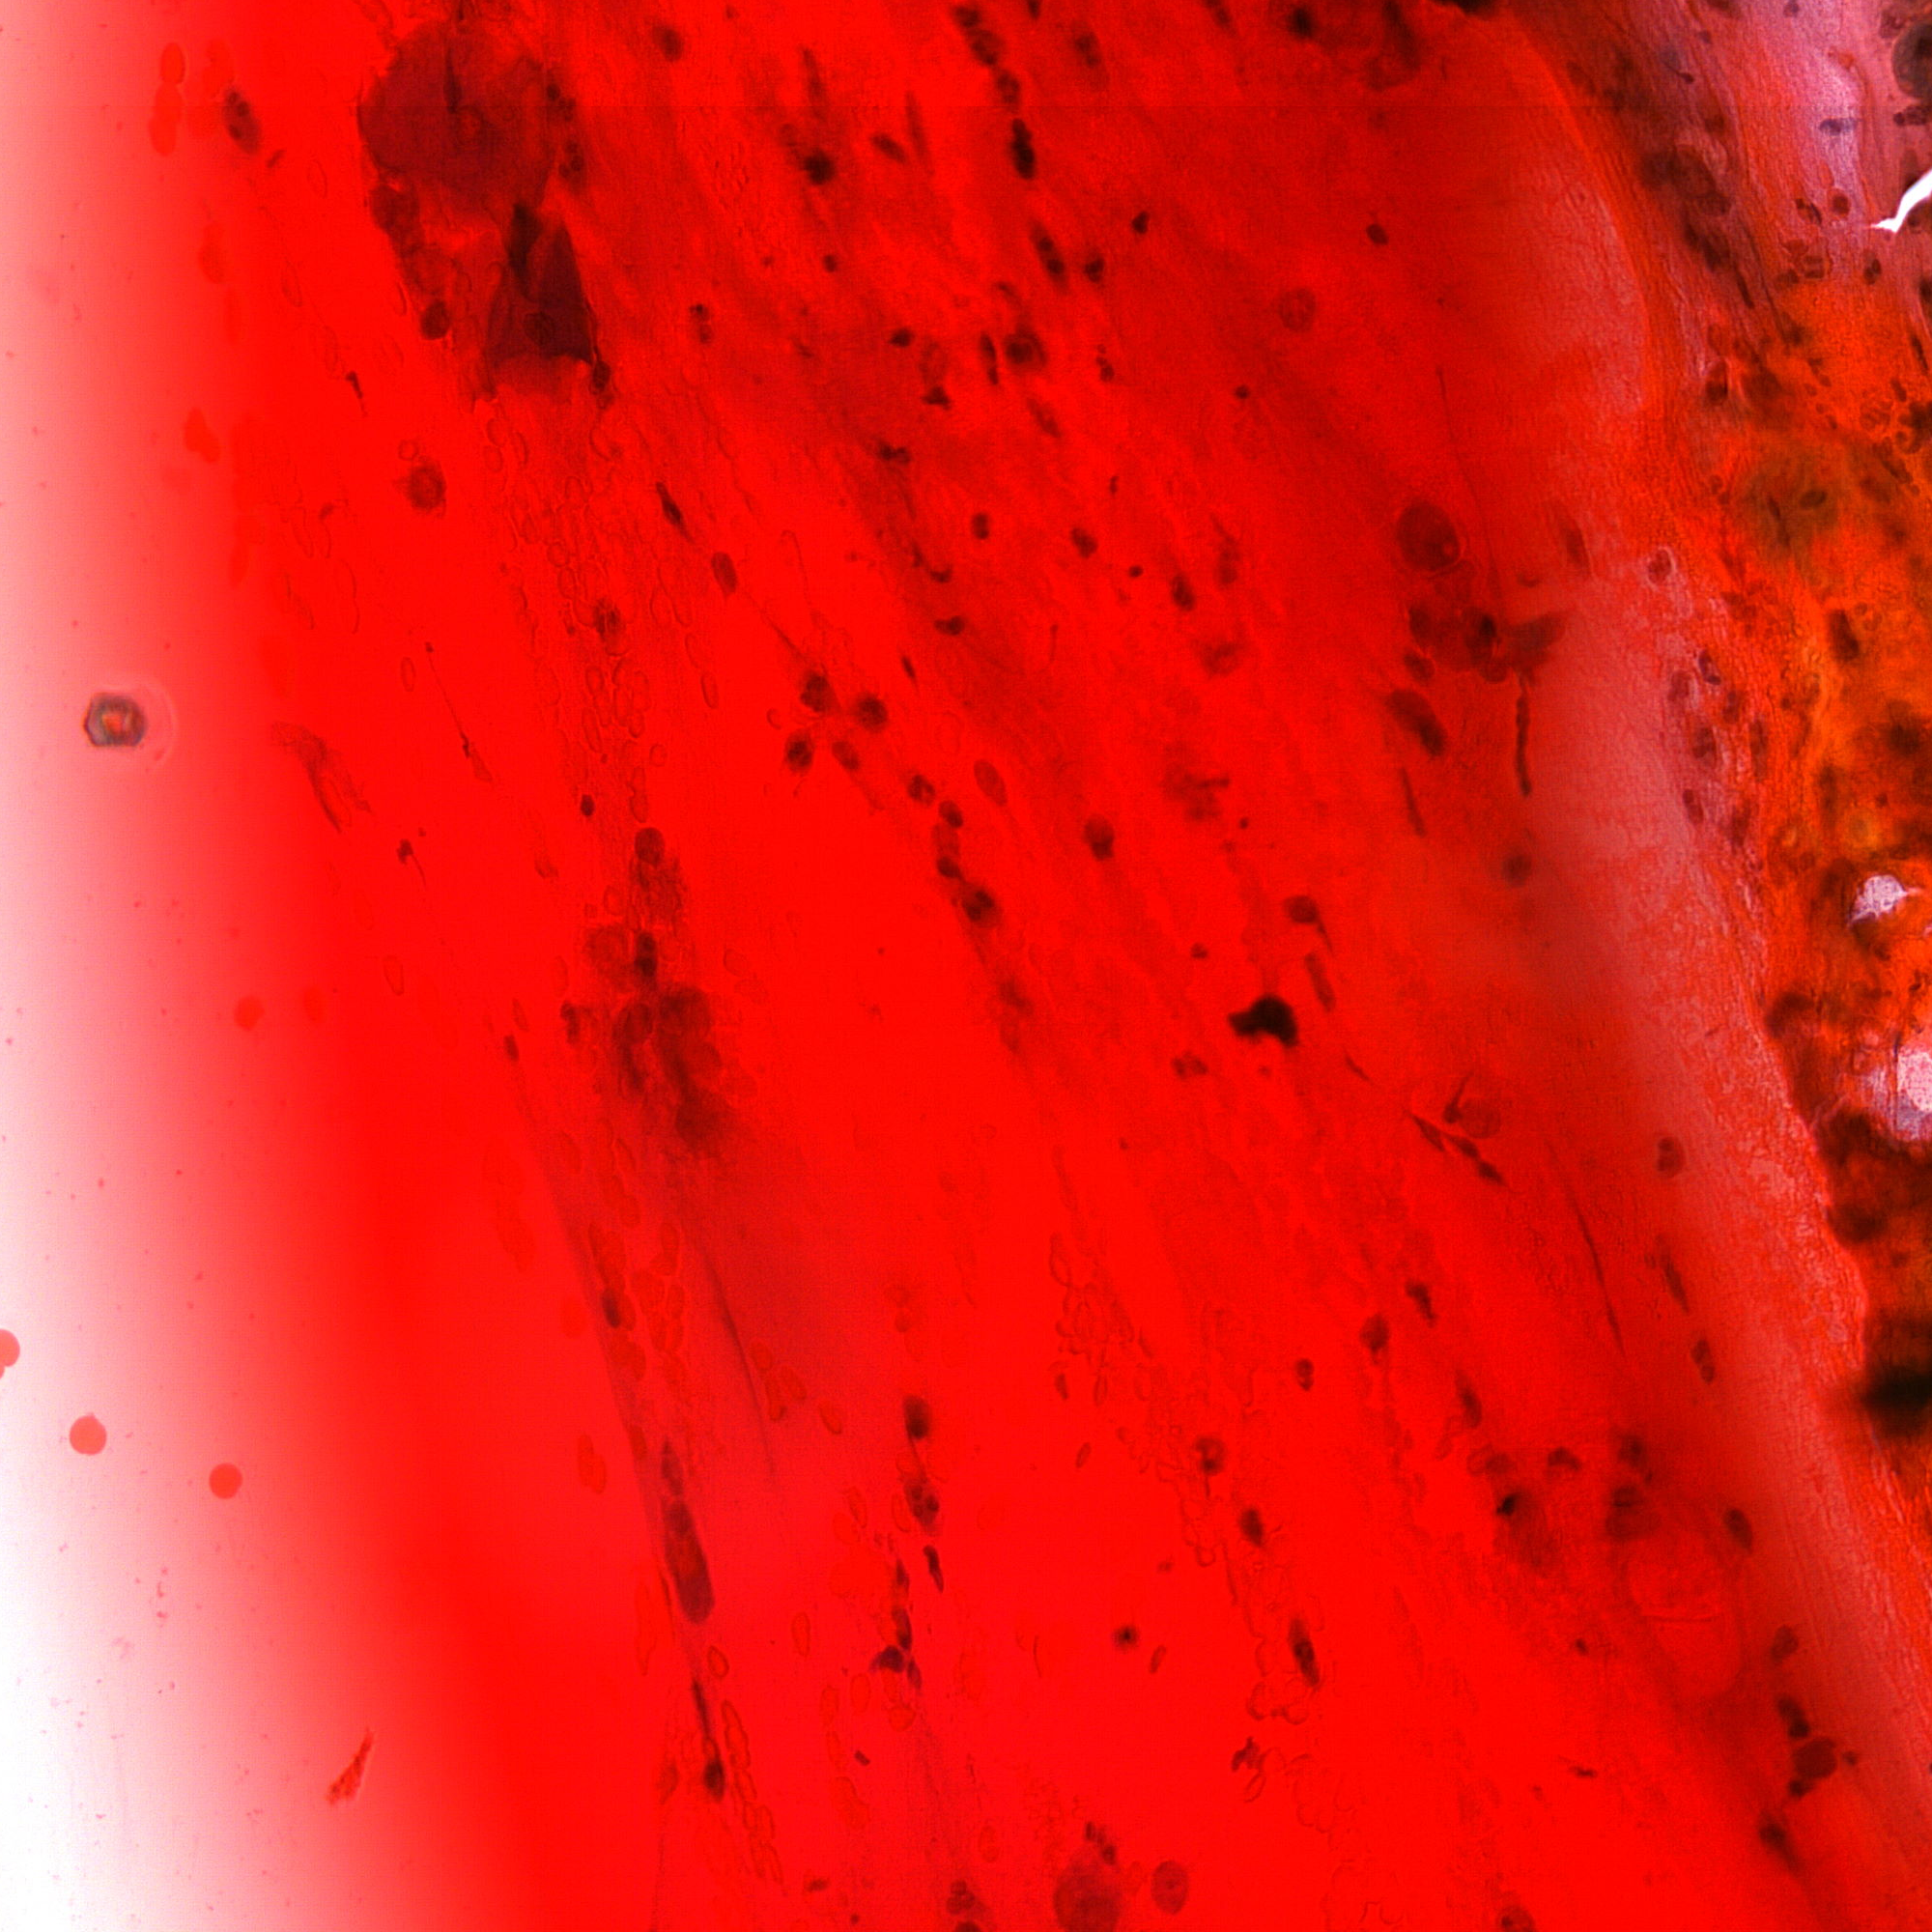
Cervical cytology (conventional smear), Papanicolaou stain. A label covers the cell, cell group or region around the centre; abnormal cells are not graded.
Interpretation: not interpretable.